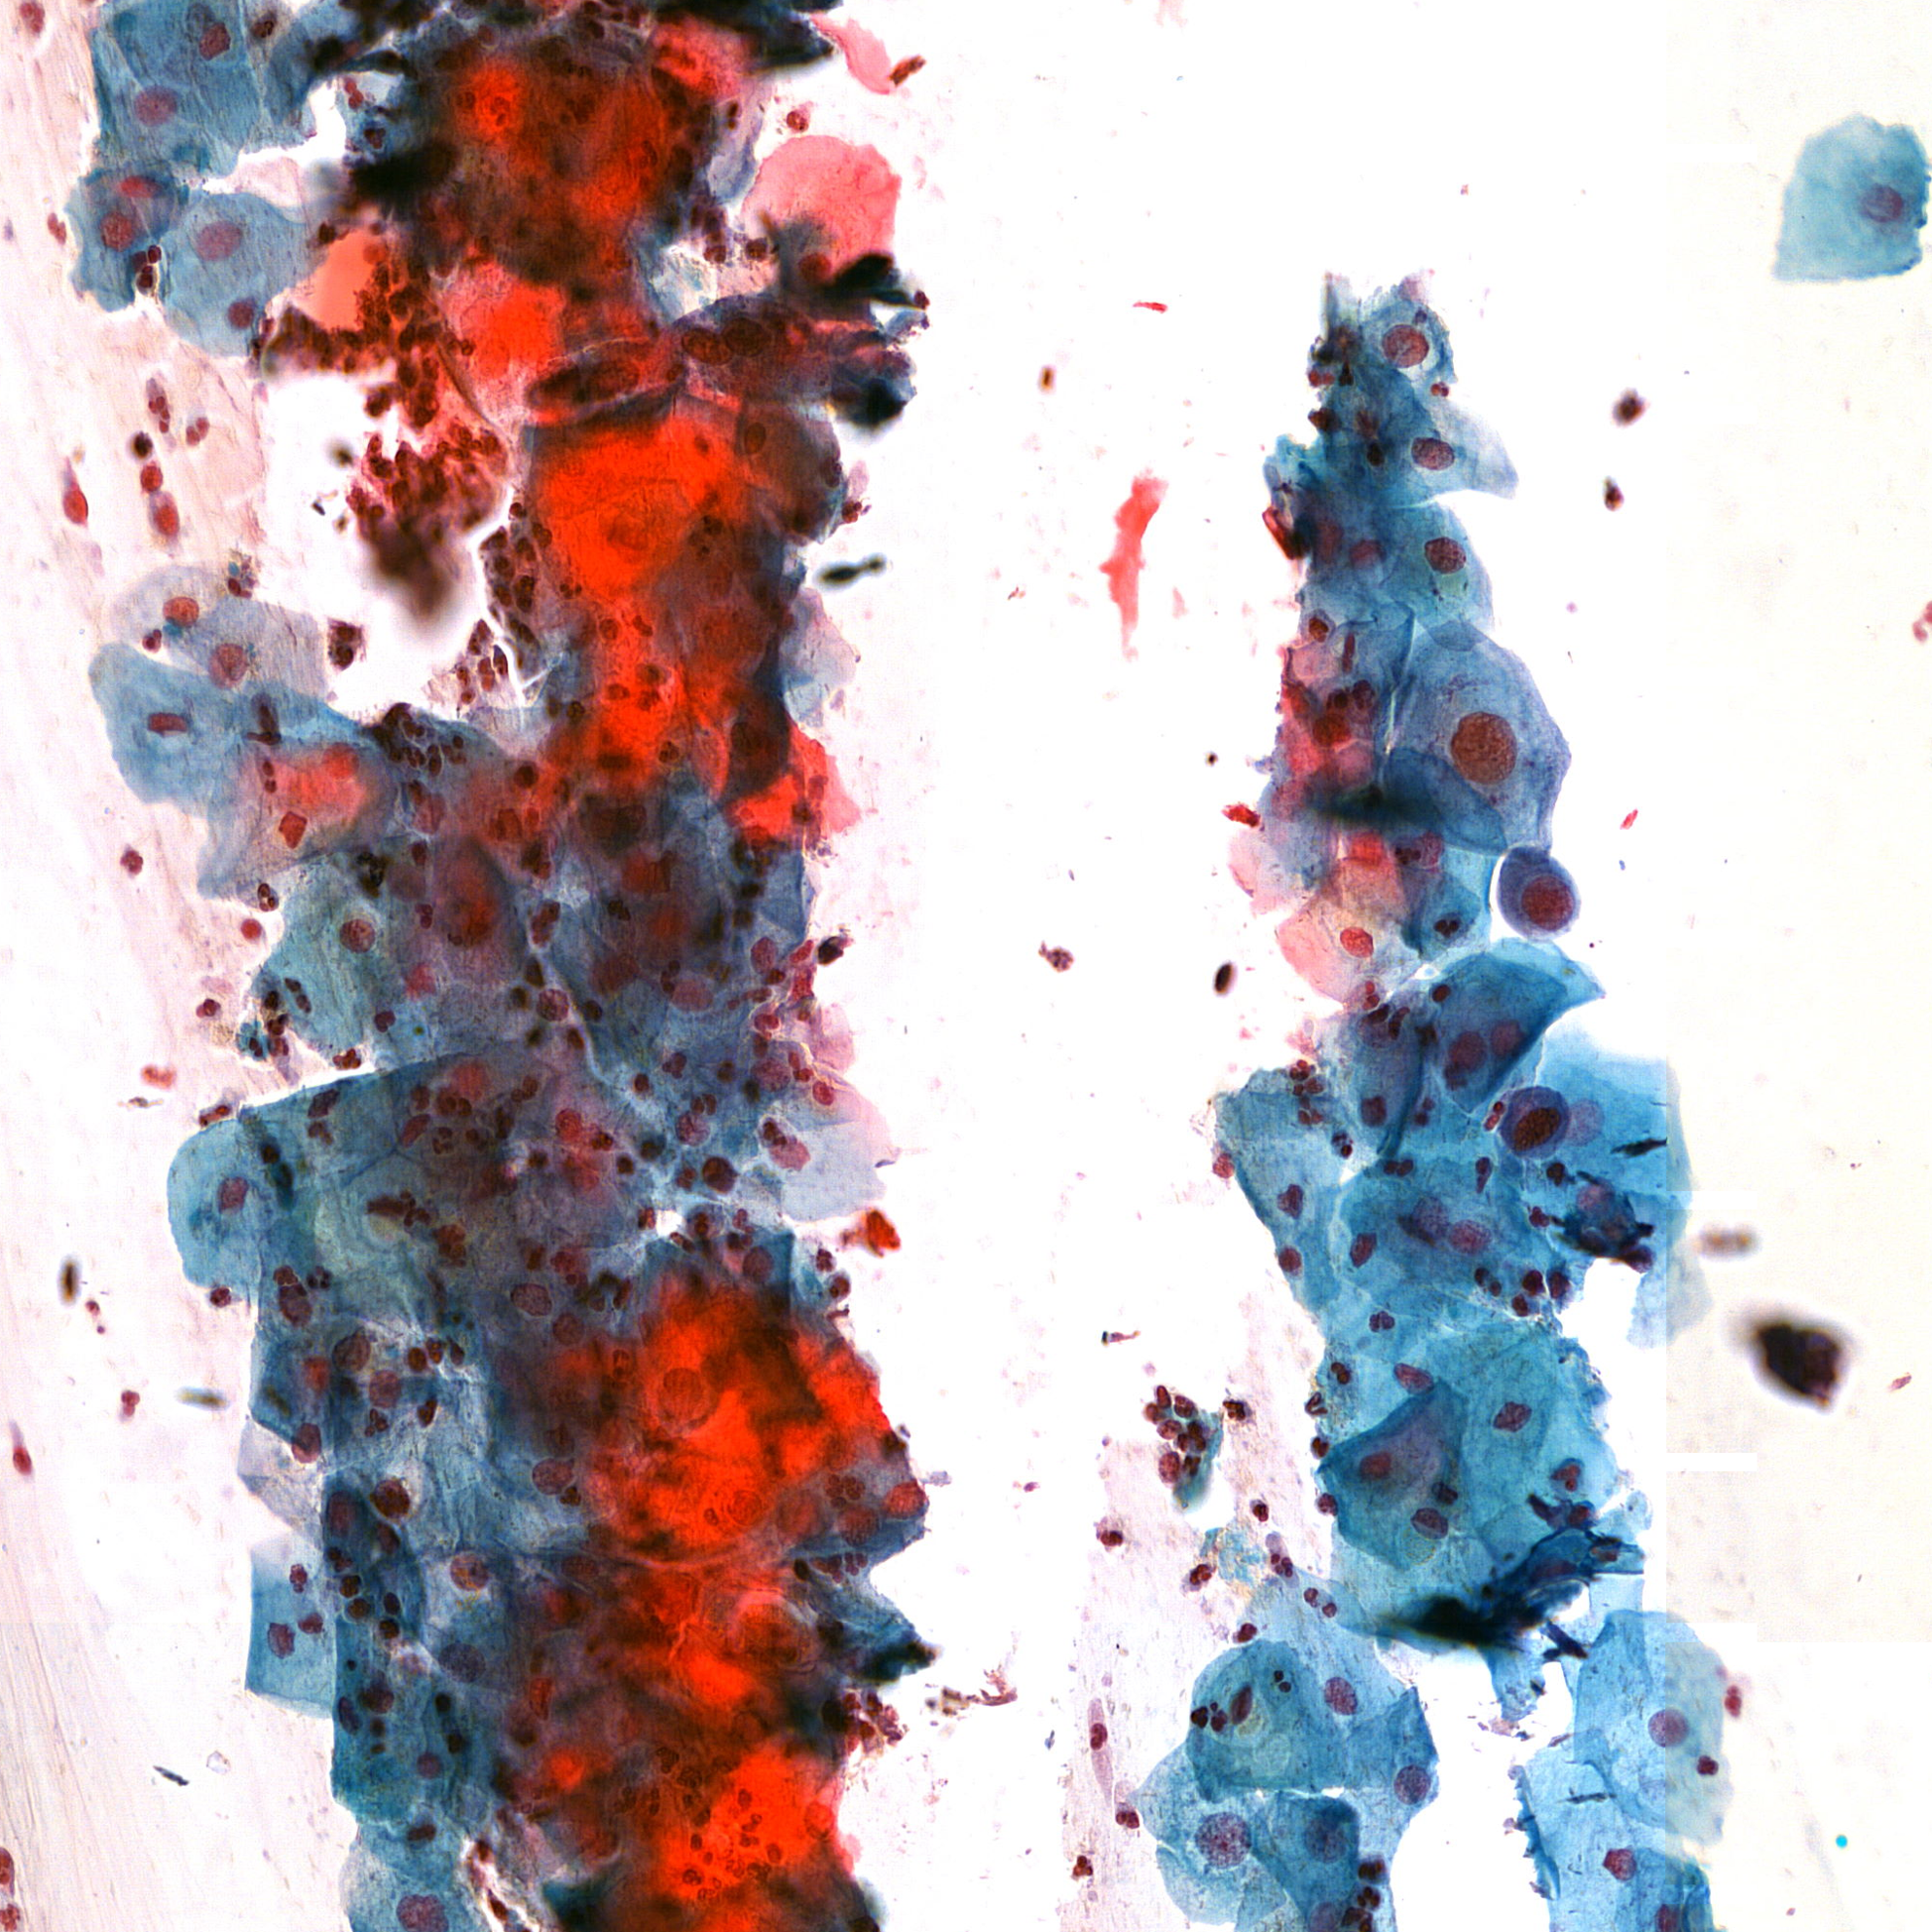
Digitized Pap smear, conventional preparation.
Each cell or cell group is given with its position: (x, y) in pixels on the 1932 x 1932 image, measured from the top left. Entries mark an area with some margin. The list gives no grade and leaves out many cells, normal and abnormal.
- (1853, 198): normal cells (NILM)
- (286, 1186): normal cells (NILM)
- (458, 1493): normal cells (NILM)
- (325, 1638): normal cells (NILM)
- (1617, 1722): normal cells (NILM)